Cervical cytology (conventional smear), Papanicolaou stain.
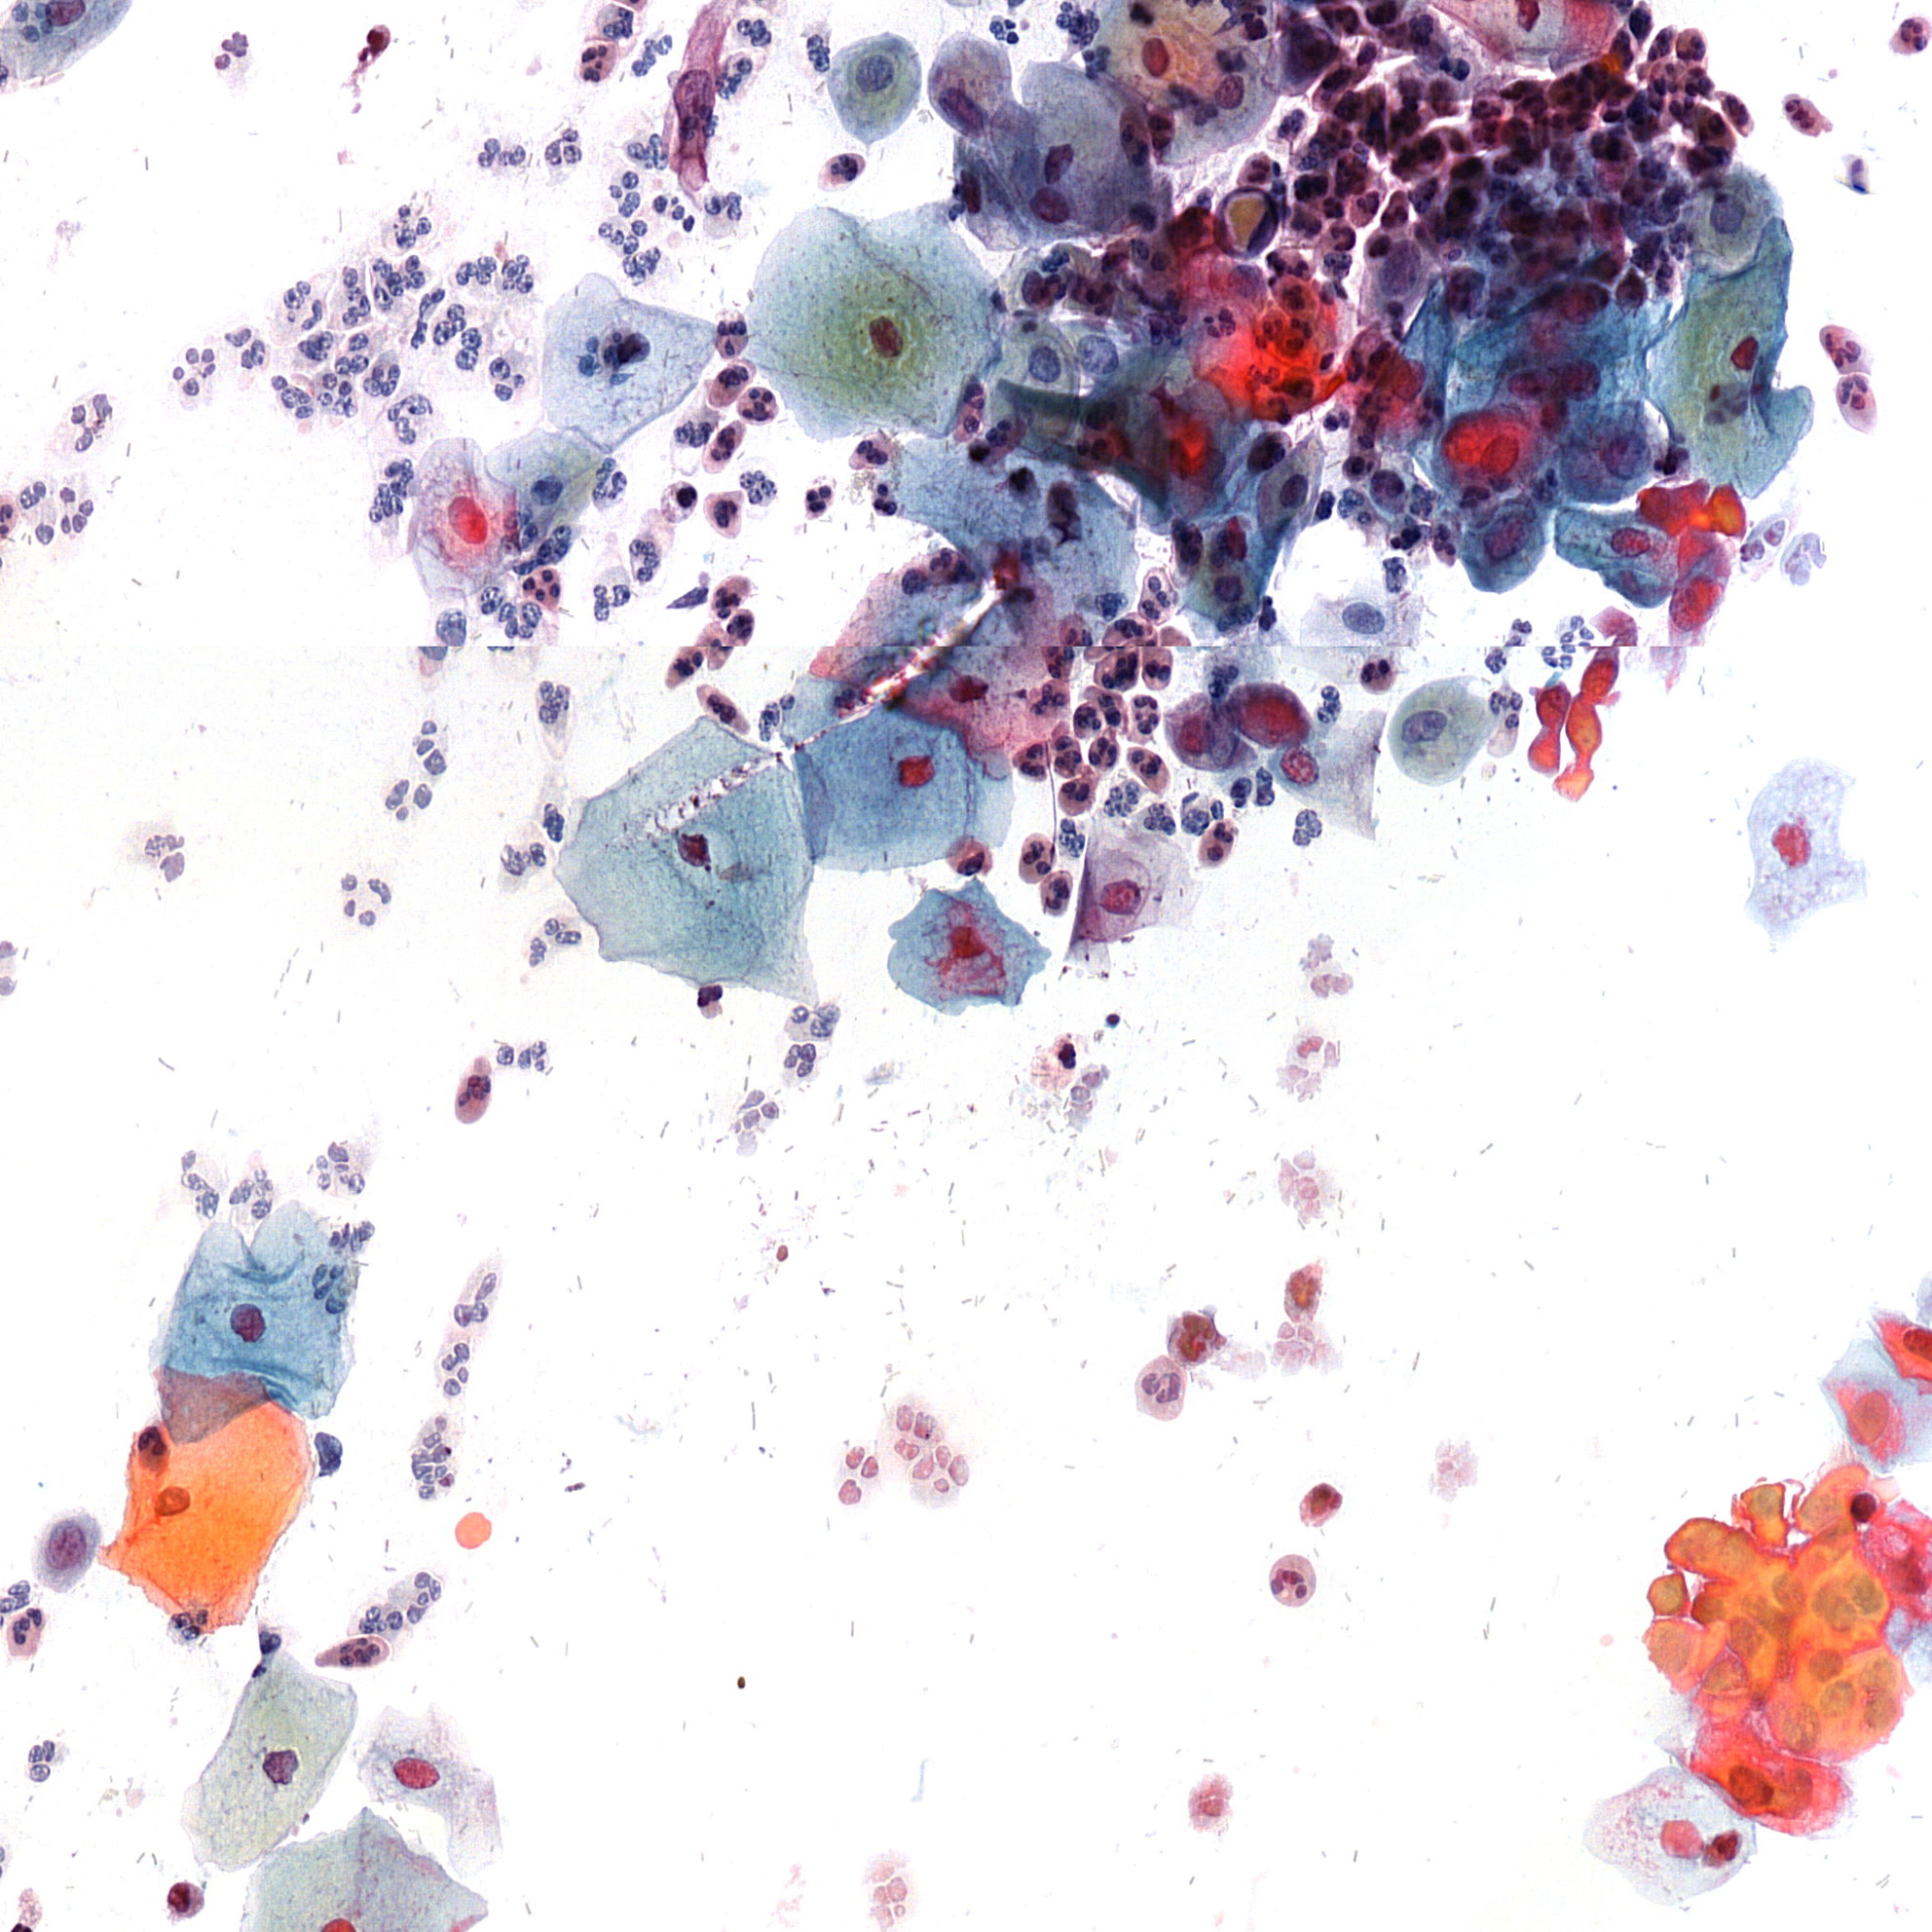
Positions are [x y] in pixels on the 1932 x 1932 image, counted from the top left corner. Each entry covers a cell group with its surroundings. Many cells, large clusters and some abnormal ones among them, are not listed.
Normal cells (NILM) at [874 94]
Abnormal epithelial cells at [1226 521]
Normal cells (NILM) at [1444 729]
Normal cells (NILM) at [230 1444]
Normal cells (NILM) at [1747 1660]